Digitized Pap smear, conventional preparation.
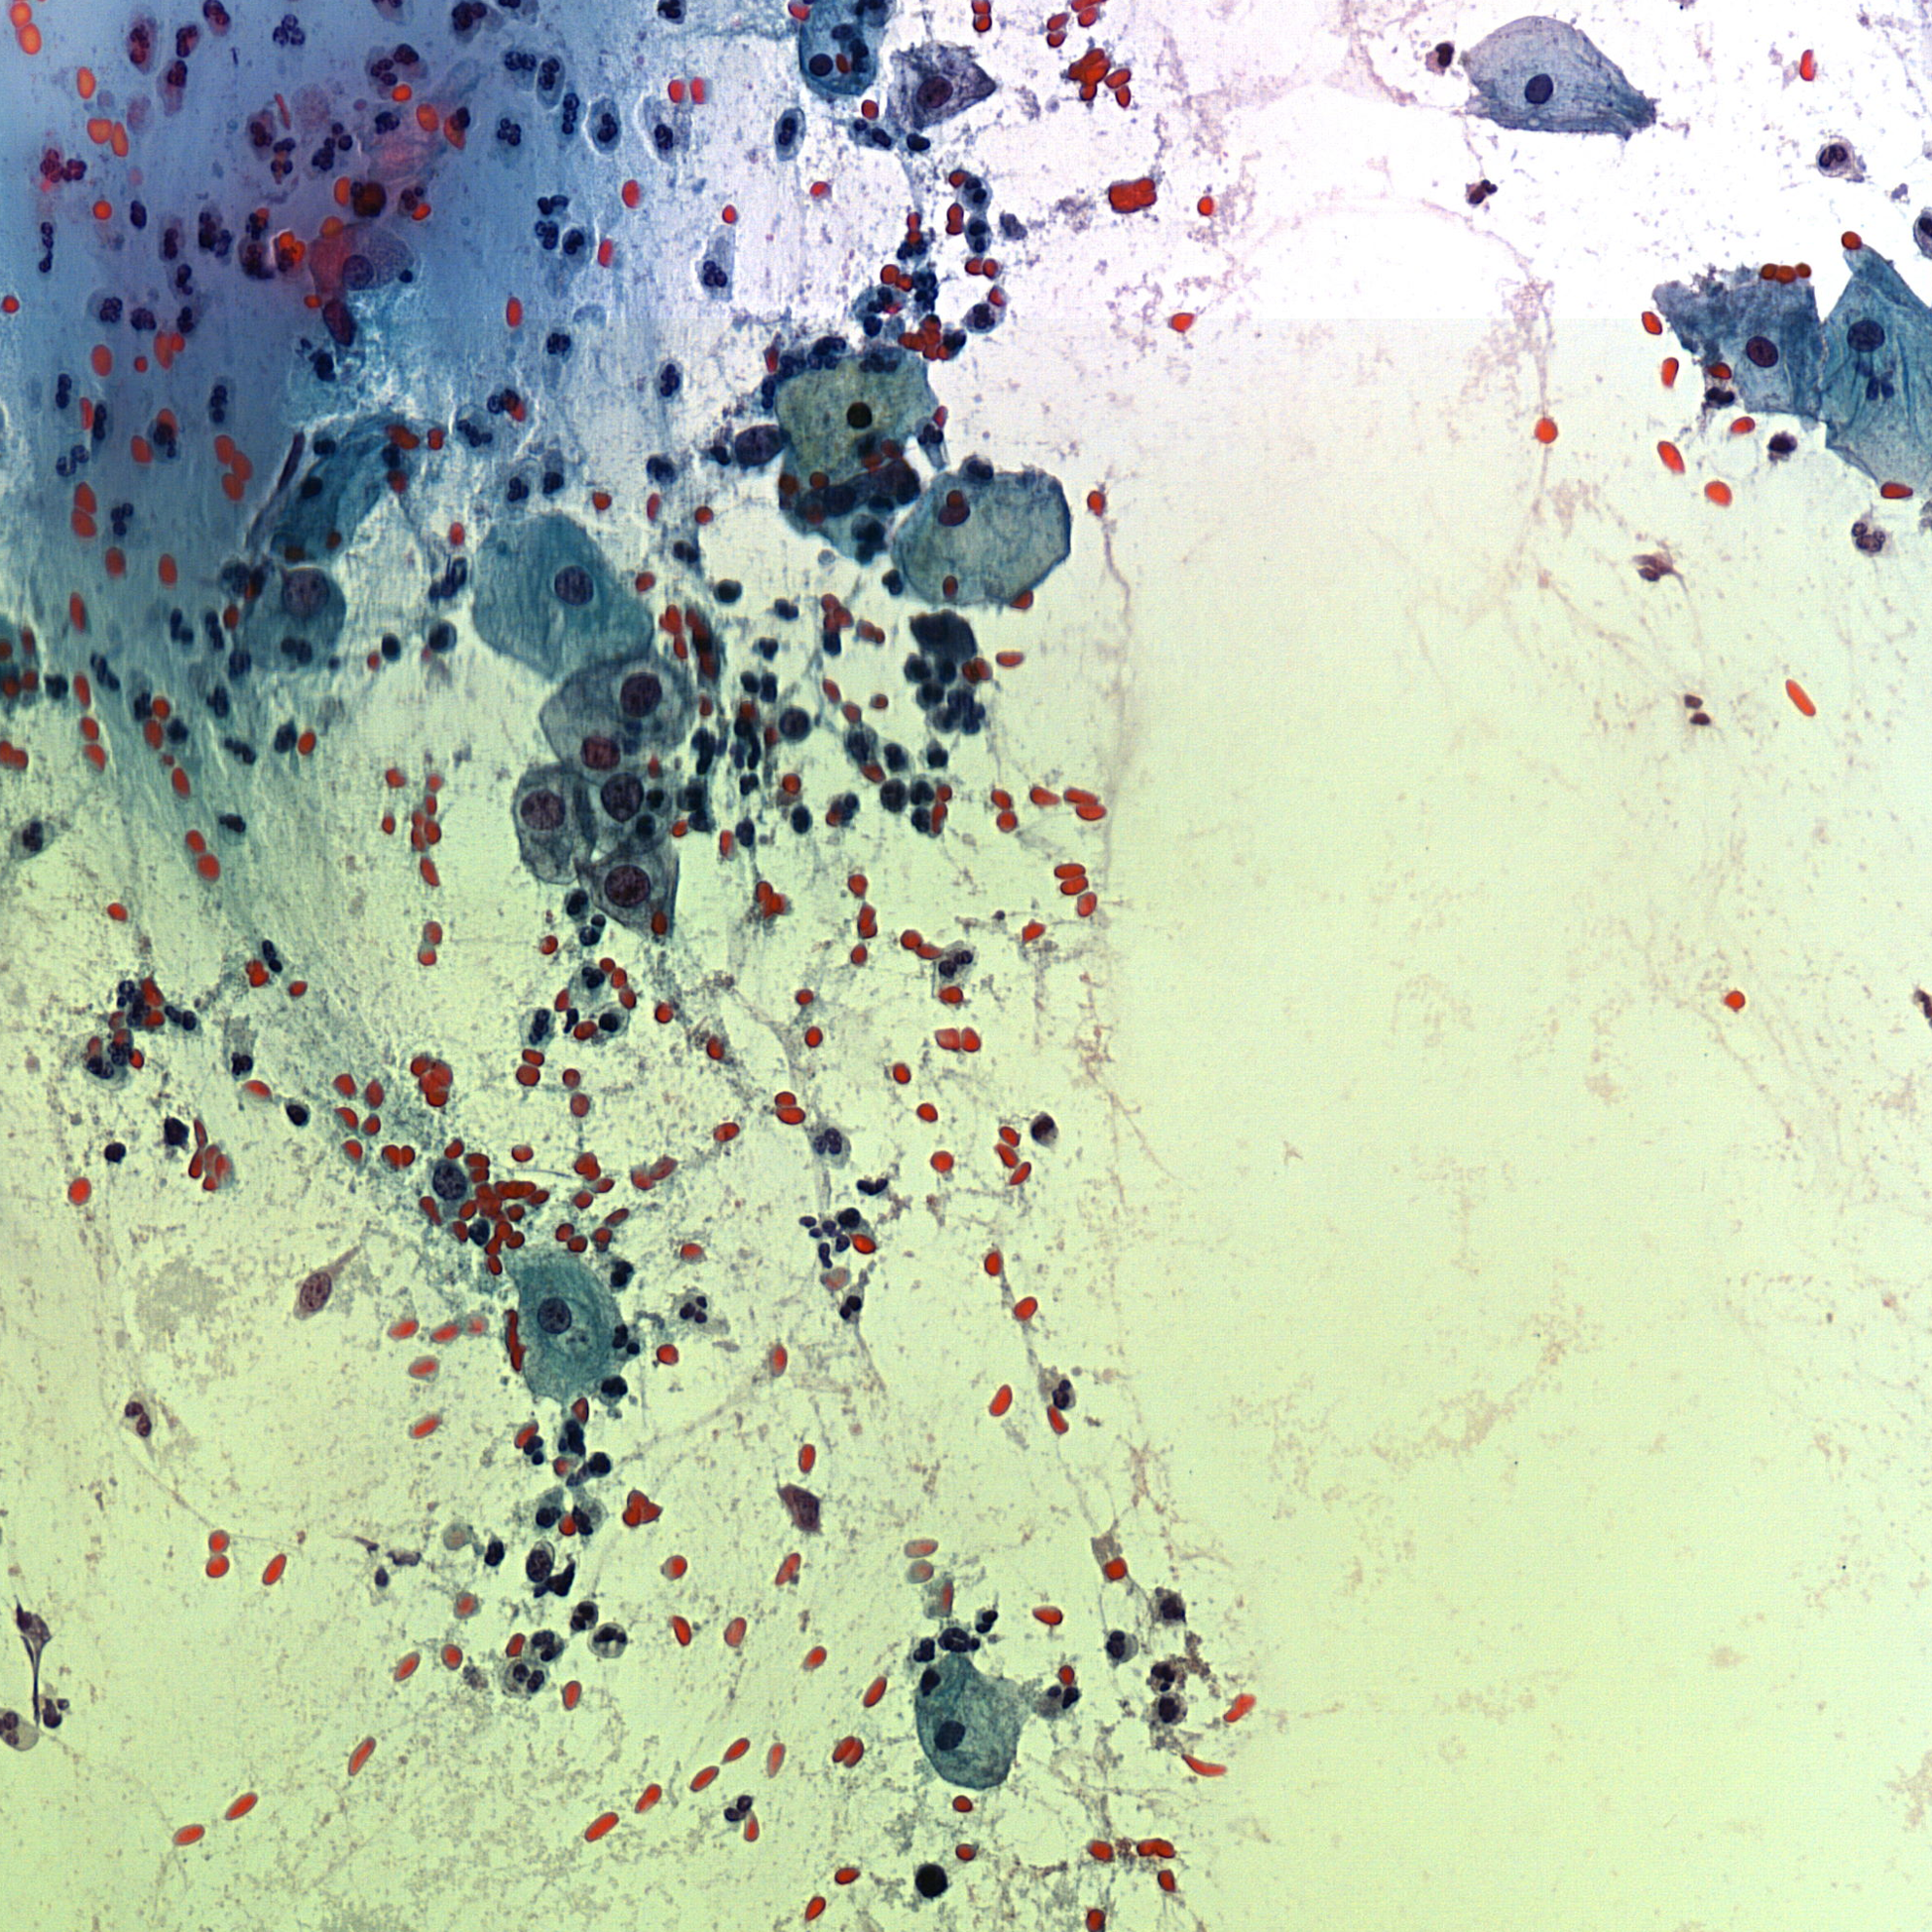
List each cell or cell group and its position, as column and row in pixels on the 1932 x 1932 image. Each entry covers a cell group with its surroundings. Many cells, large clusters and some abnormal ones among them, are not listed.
- column 1561, row 66: normal cells (NILM)
- column 1750, row 384: normal cells (NILM)
- column 580, row 627: epithelial cell abnormality
- column 566, row 1322: normal cells (NILM)
- column 971, row 1724: normal cells (NILM)